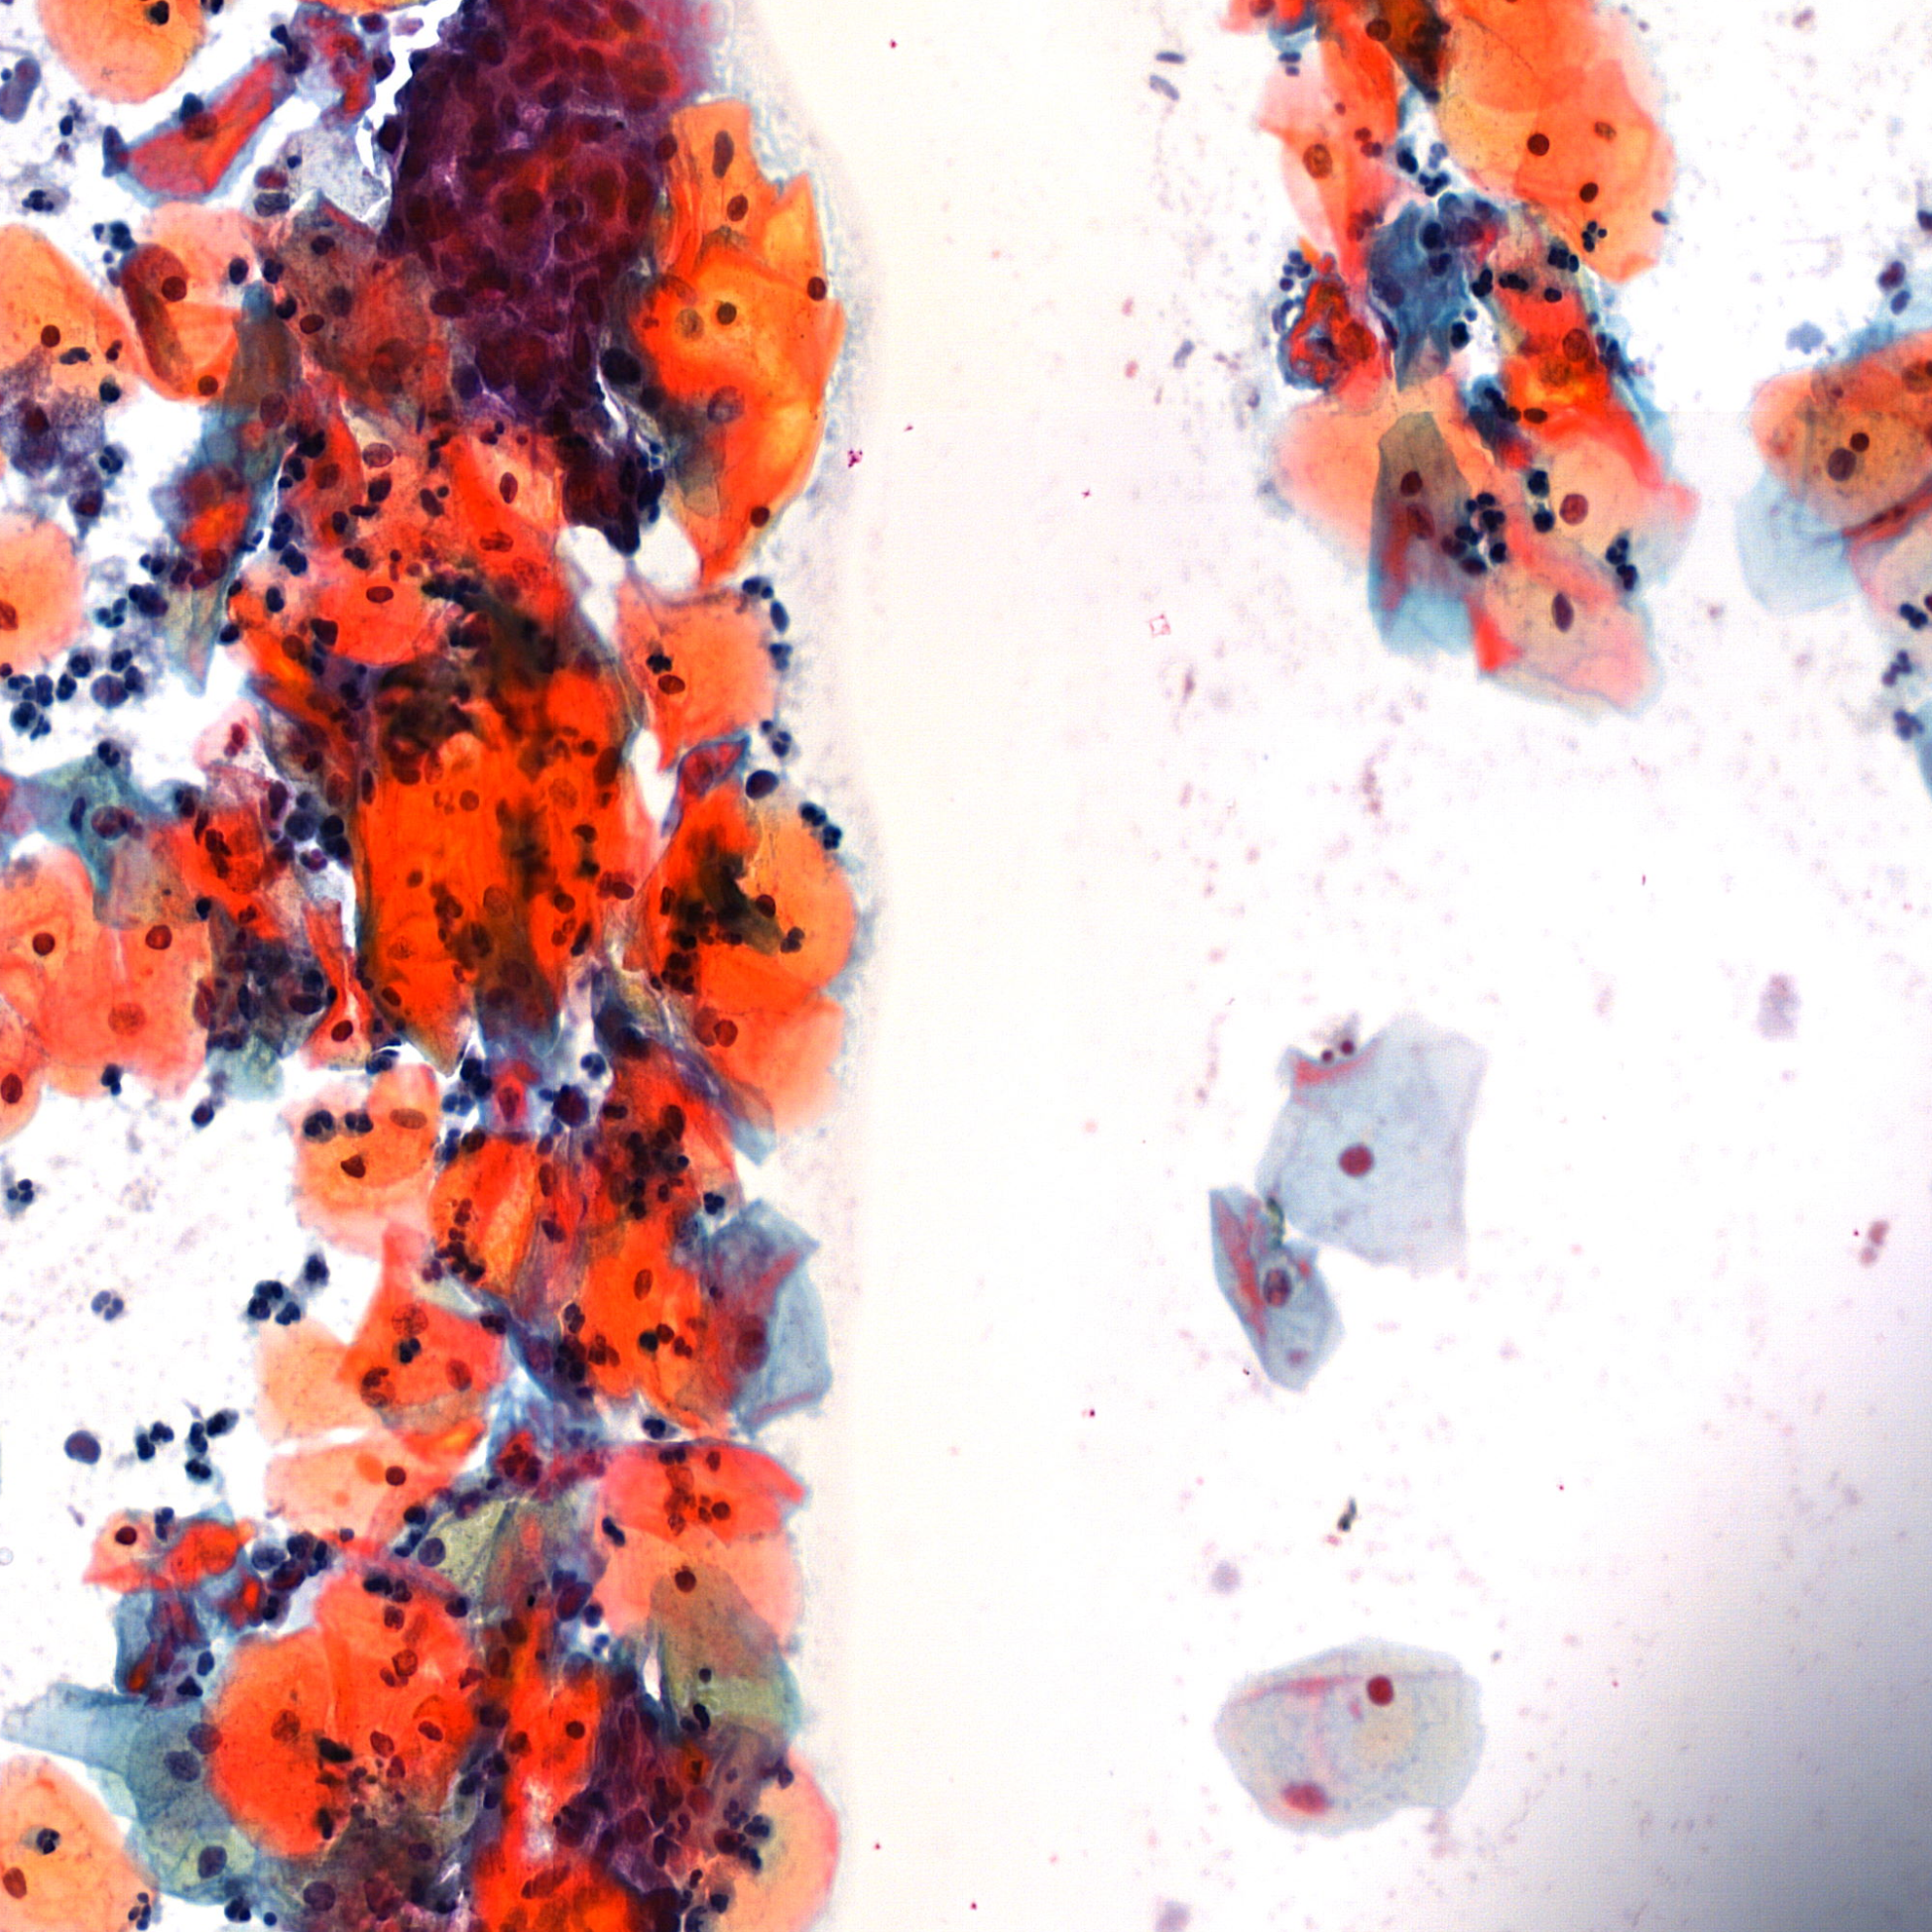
Digitized Pap smear, conventional preparation.
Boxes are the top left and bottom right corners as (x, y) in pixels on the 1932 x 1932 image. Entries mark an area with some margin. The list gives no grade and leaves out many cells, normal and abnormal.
1. Epithelial cell abnormality: (1277, 115), (1607, 444)
2. Normal, NILM: (1654, 334), (1932, 696)
3. Normal, NILM: (1269, 342), (1590, 742)